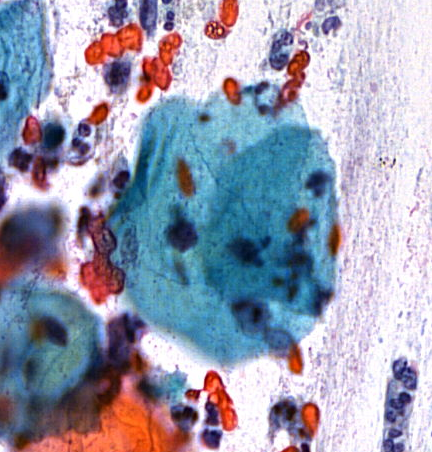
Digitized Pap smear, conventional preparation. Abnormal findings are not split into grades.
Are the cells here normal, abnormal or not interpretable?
No epithelial abnormality (NILM).